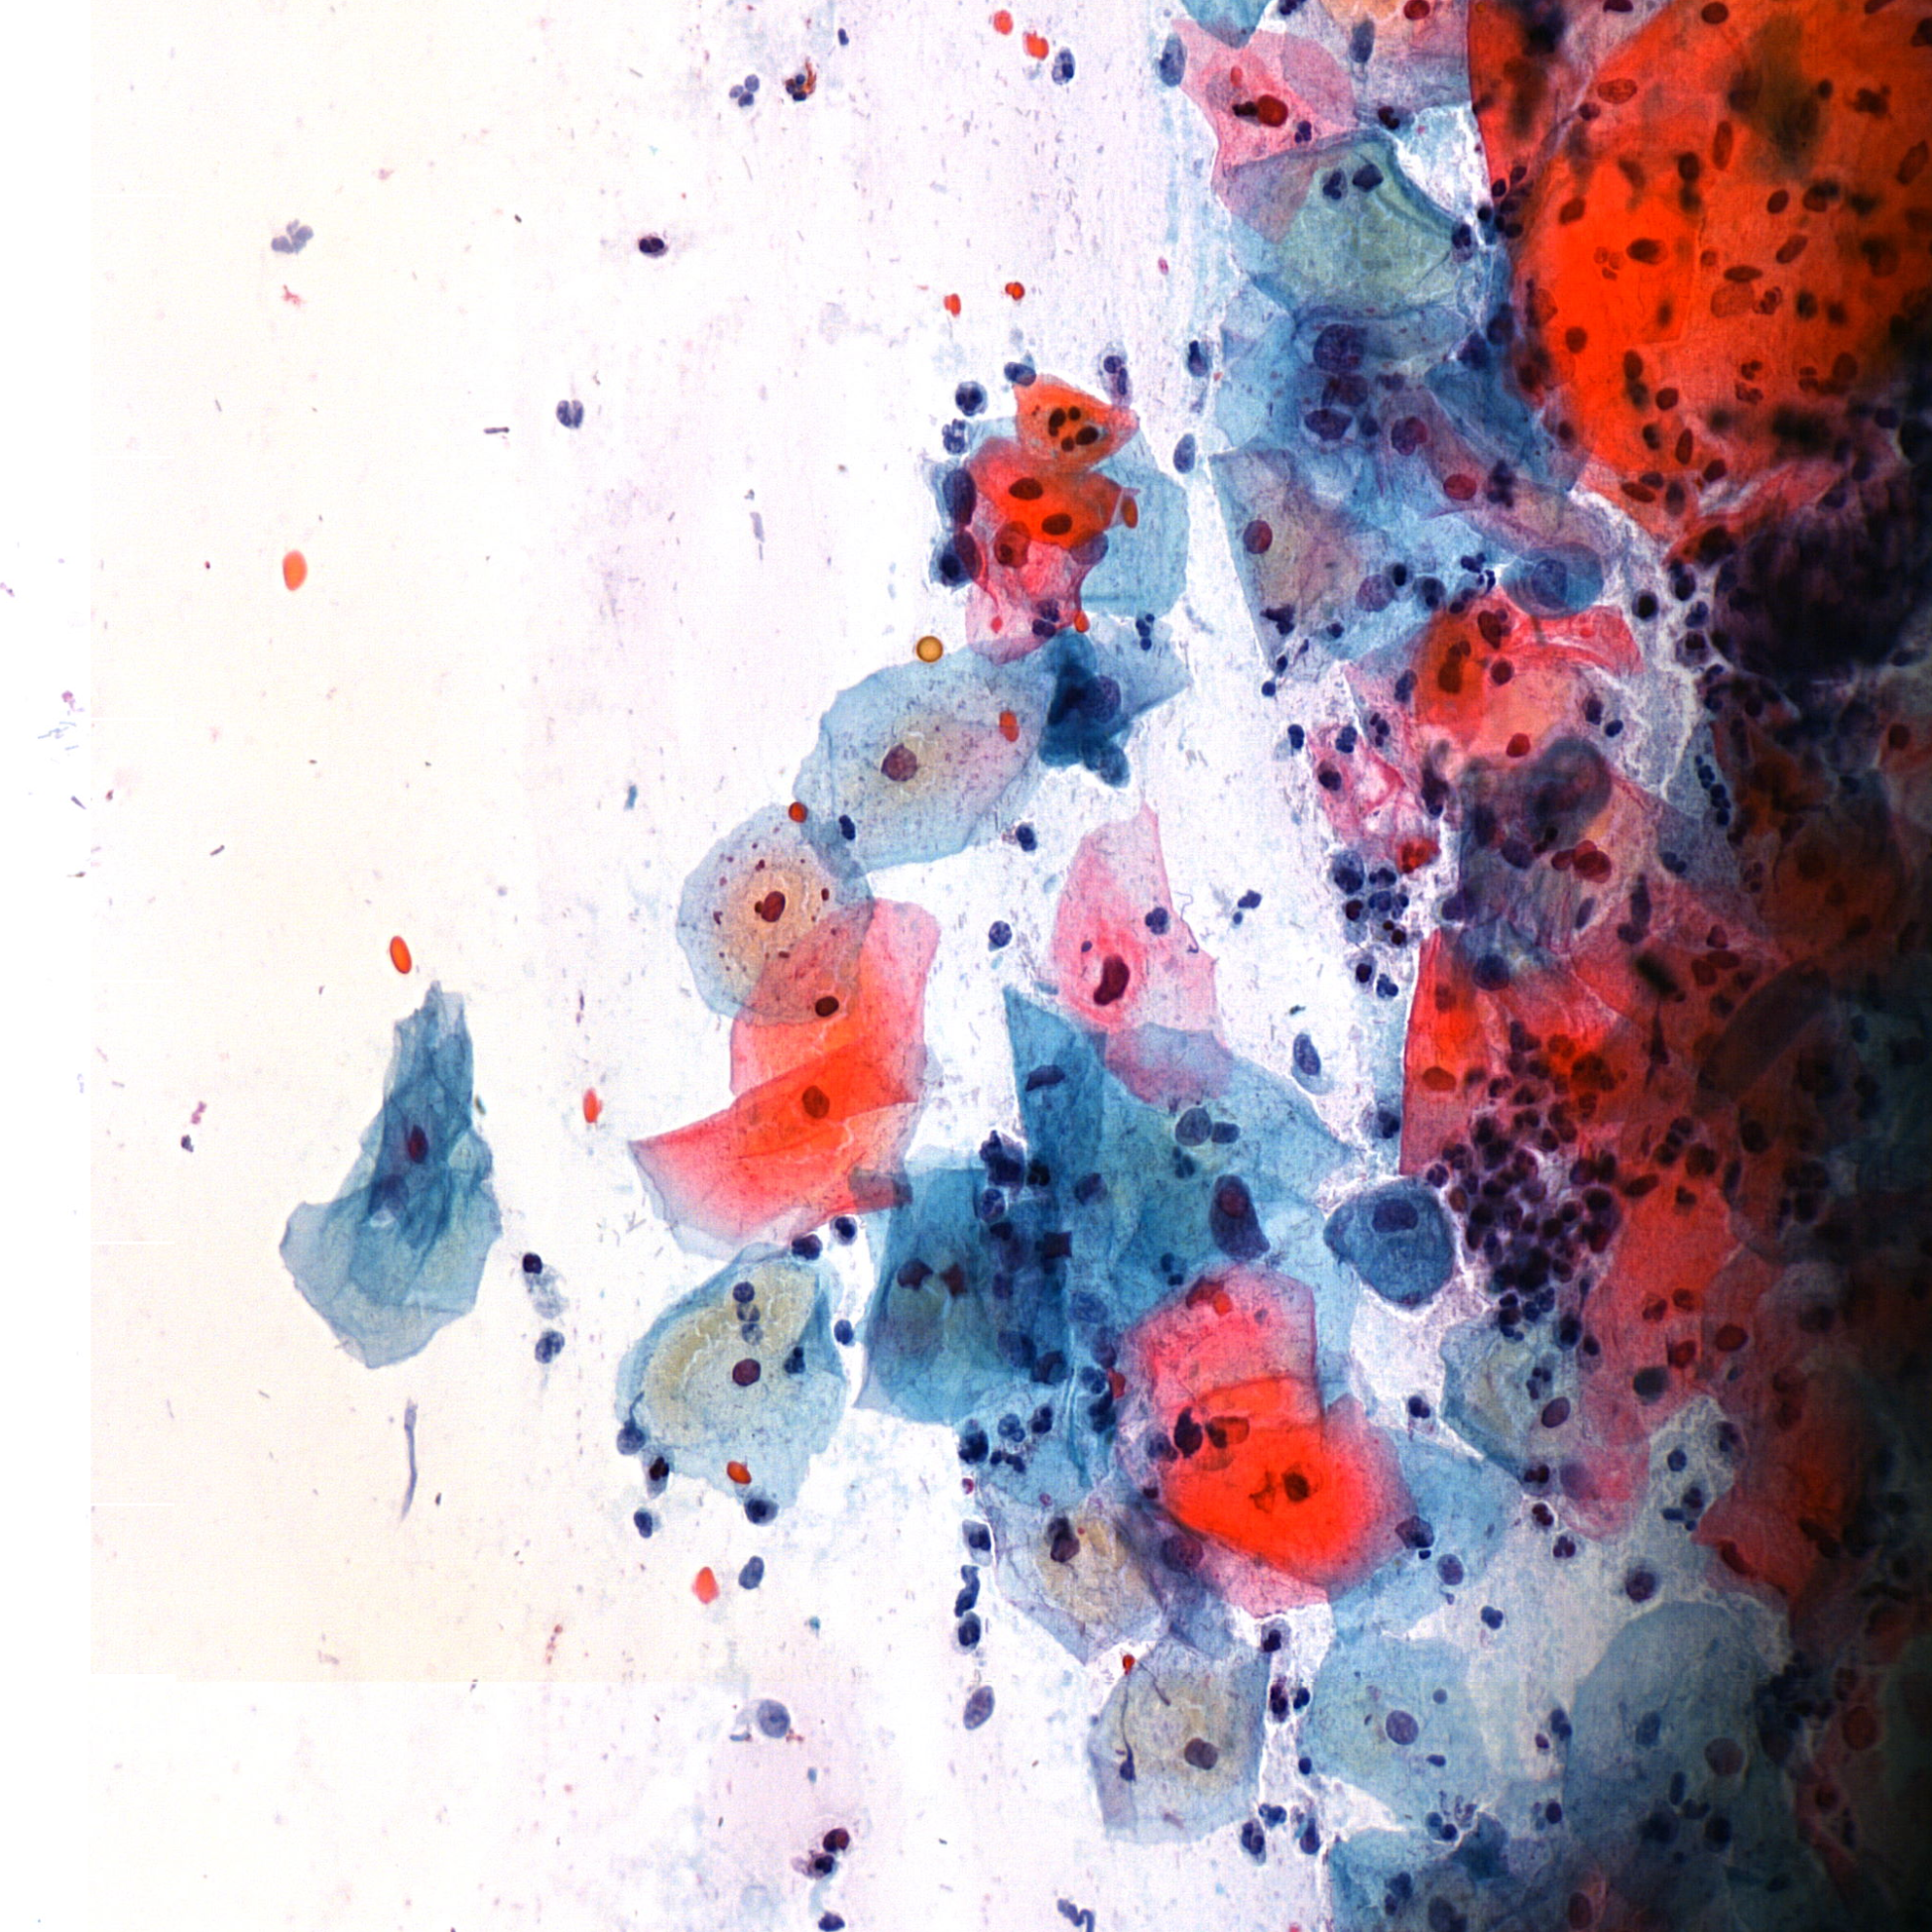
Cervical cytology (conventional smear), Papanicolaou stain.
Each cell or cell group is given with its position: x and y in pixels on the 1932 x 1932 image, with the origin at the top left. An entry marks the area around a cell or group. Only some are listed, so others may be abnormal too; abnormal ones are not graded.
1. Negative for intraepithelial lesion or malignancy (NILM): x=393, y=1179
2. Epithelial cell abnormality: x=1392, y=1247
3. Negative for intraepithelial lesion or malignancy (NILM): x=730, y=1388
4. Negative for intraepithelial lesion or malignancy (NILM): x=1494, y=1389